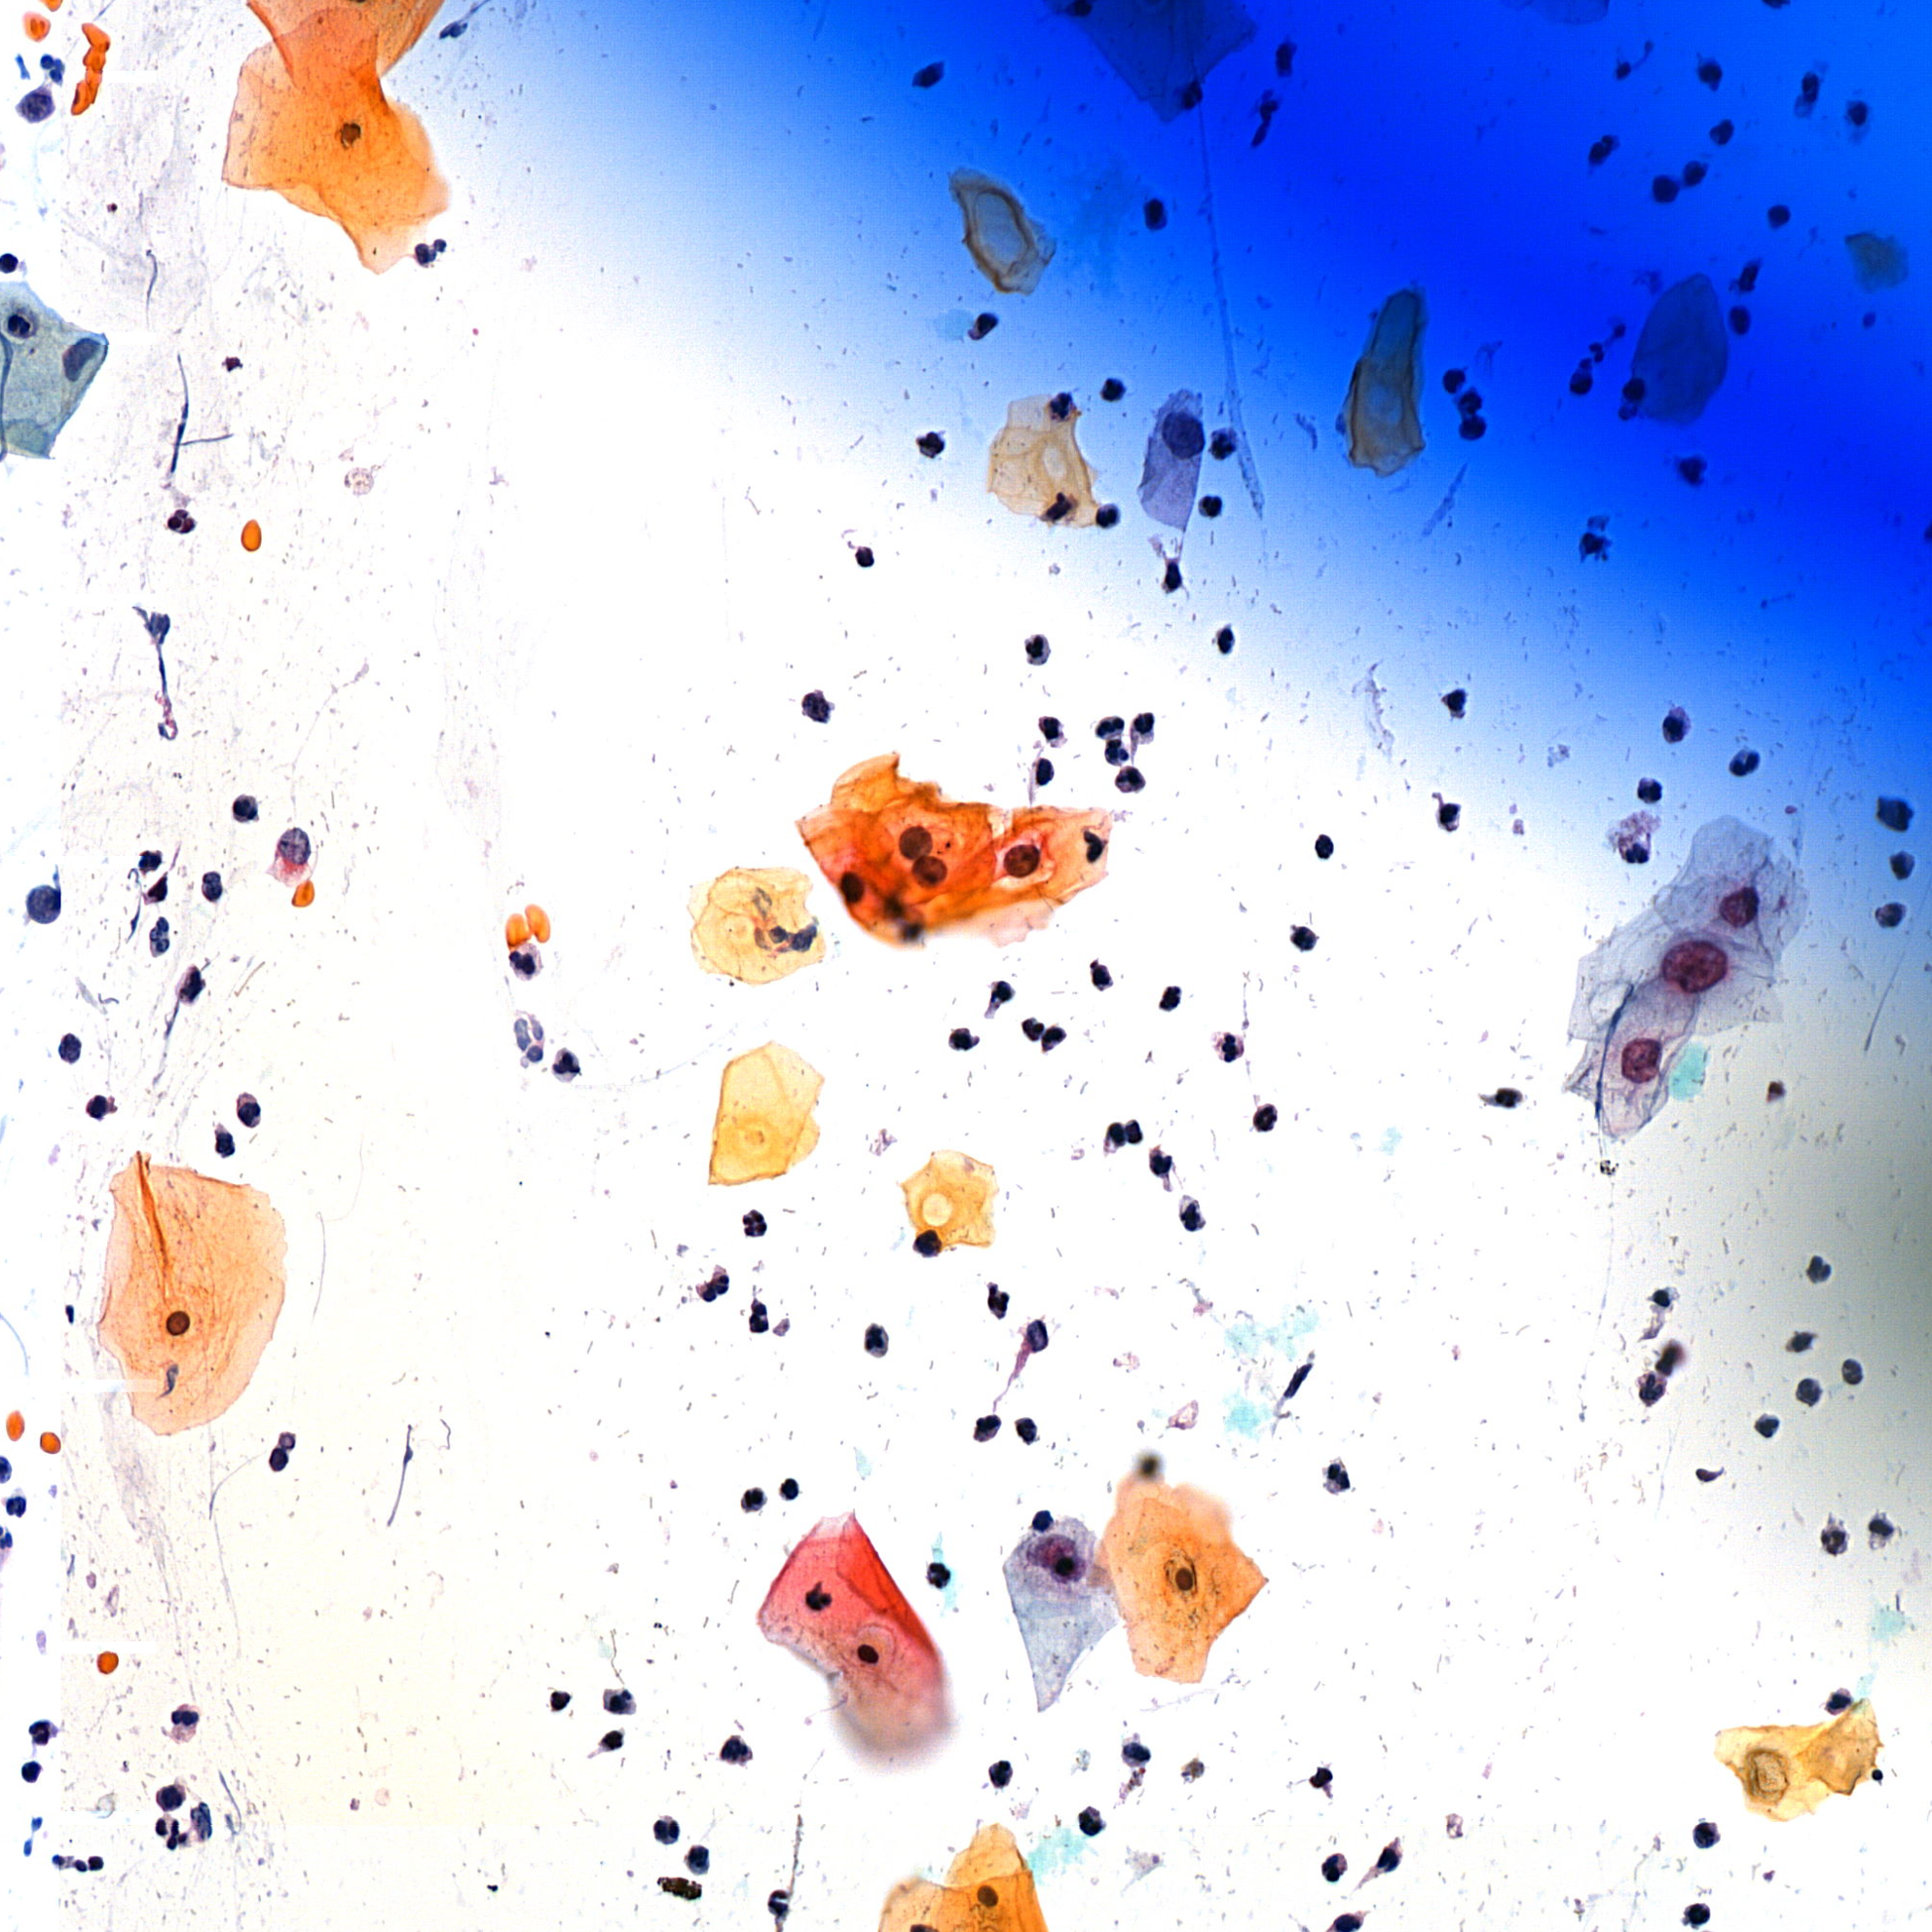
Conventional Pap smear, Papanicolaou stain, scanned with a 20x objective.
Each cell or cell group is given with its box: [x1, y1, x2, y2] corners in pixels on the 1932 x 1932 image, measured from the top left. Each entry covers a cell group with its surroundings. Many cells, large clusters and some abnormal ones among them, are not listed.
1. Epithelial cell abnormality: [1501, 829, 1806, 1181]